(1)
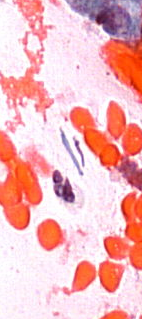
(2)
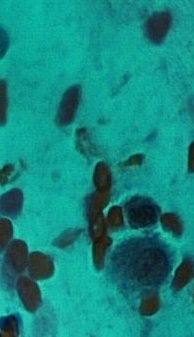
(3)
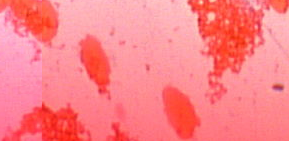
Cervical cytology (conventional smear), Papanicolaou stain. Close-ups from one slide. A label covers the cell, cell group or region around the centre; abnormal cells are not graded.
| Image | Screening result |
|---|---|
| 1 | not interpretable |
| 2 | not interpretable |
| 3 | not interpretable |